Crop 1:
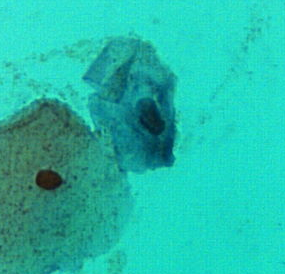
Digitized Pap smear, conventional preparation.
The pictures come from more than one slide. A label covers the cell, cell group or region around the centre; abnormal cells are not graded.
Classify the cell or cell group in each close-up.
Seen here: negative for intraepithelial lesion or malignancy (NILM).
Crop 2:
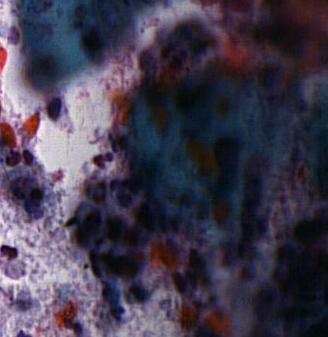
Classified as not suitable for evaluation.
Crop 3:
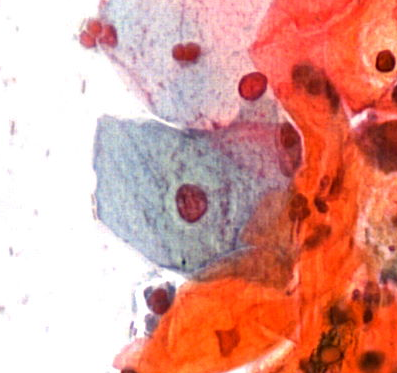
Interpretation: negative for intraepithelial lesion or malignancy (NILM).
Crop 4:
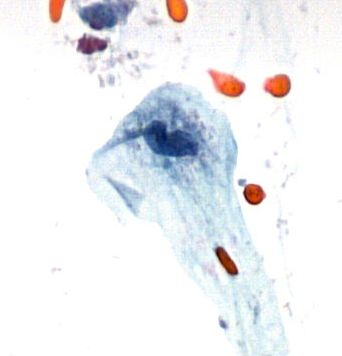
Seen here: abnormal epithelial cells.